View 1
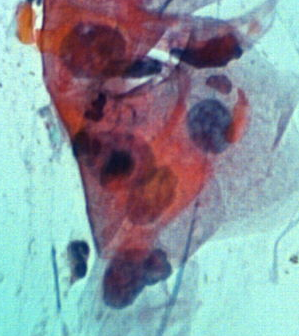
Papanicolaou-stained cervical smear.
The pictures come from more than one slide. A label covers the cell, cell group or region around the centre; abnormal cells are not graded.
{"screening_result": "abnormal cells (epithelial cell abnormality)"}
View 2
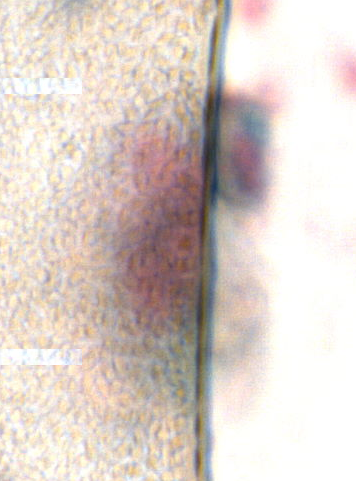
{"screening_result": "not interpretable"}
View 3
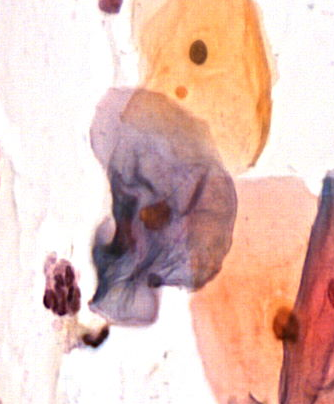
{"screening_result": "normal cells (NILM)"}
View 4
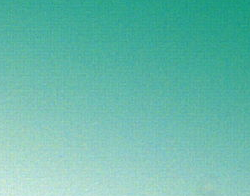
{"screening_result": "not interpretable"}